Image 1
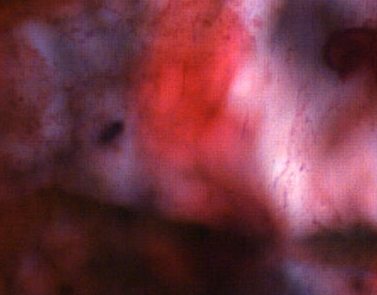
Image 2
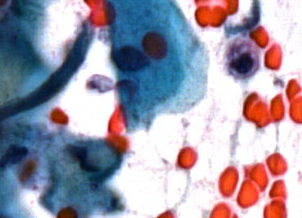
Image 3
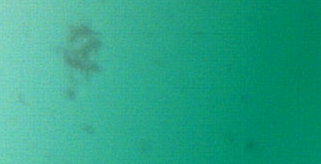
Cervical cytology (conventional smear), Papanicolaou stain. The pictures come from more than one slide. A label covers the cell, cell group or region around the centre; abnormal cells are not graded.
Image 1: not interpretable
Image 2: normal, NILM
Image 3: not interpretable